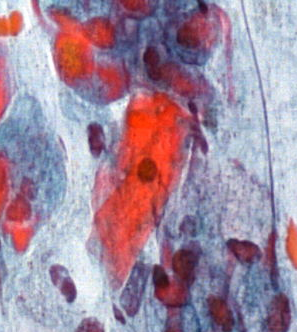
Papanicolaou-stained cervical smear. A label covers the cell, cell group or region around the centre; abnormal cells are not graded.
{"screening_result": "normal cells (NILM)"}